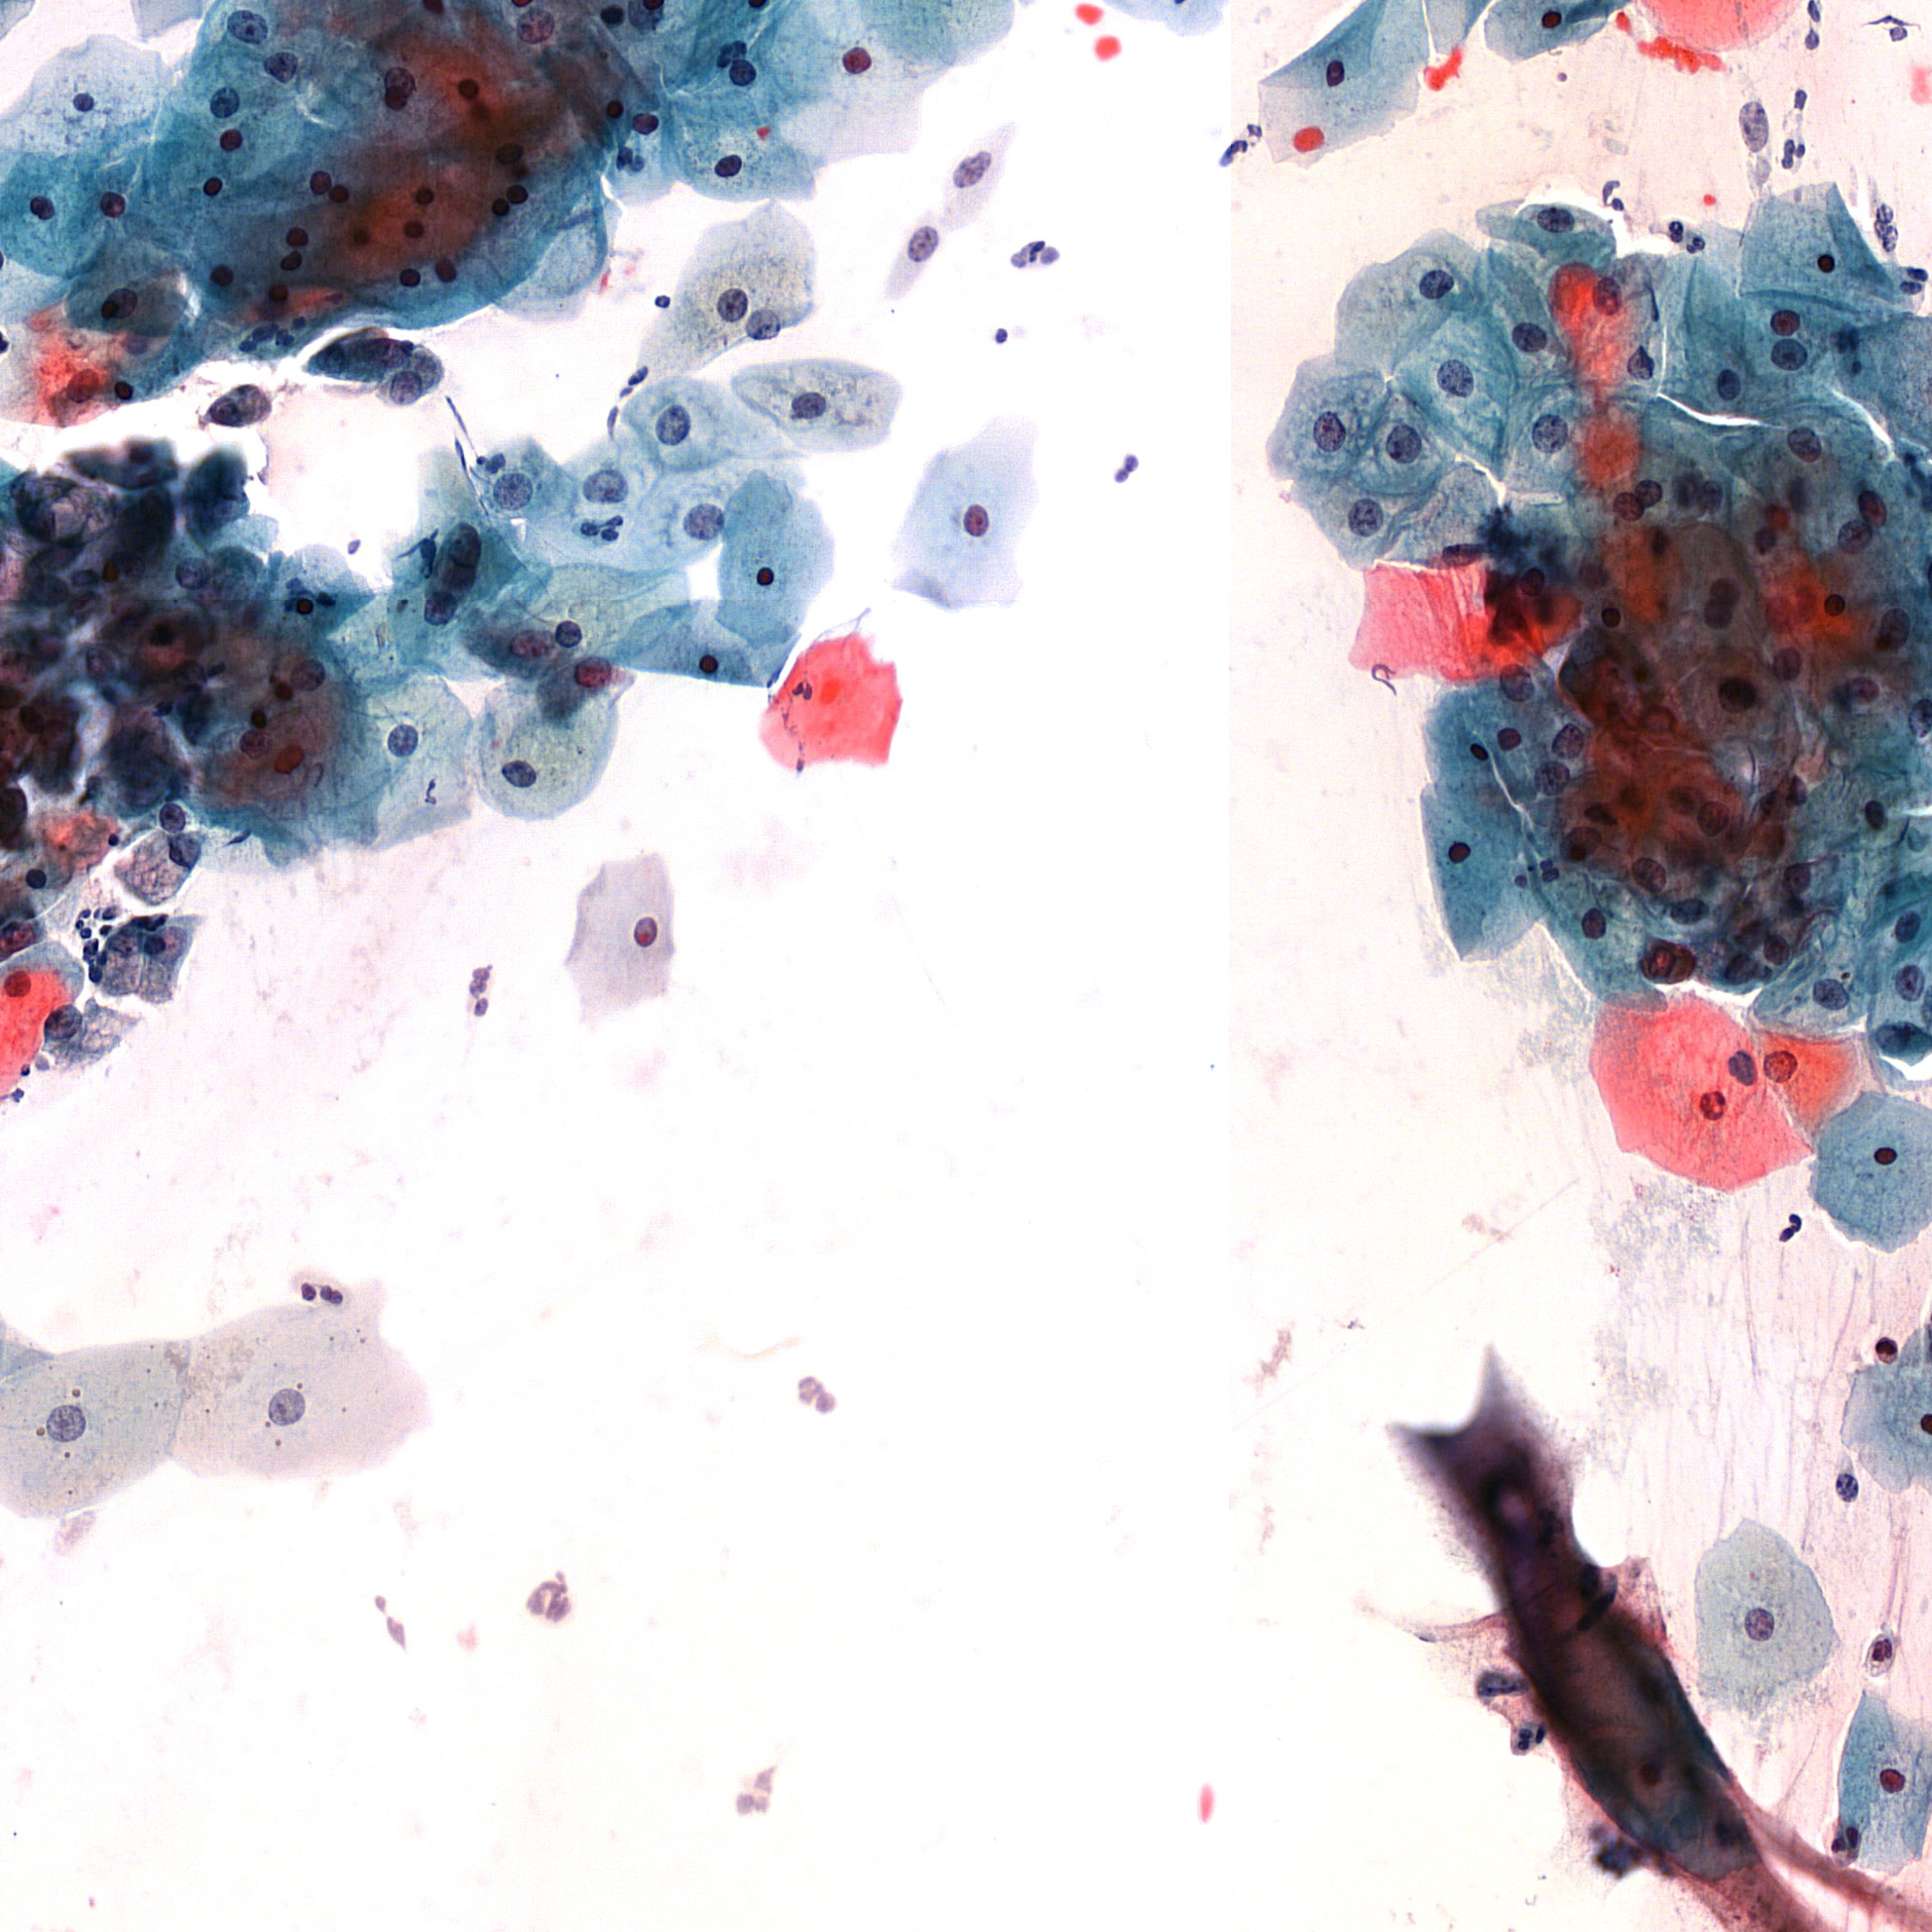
Papanicolaou-stained cervical smear.
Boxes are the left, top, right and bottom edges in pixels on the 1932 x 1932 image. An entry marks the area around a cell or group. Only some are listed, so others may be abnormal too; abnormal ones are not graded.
- left=1193, top=300, right=1559, bottom=629: normal cells (NILM)
- left=0, top=379, right=168, bottom=647: abnormal cells (epithelial cell abnormality)
- left=806, top=352, right=1112, bottom=692: normal cells (NILM)
- left=1797, top=1688, right=1932, bottom=1927: normal cells (NILM)